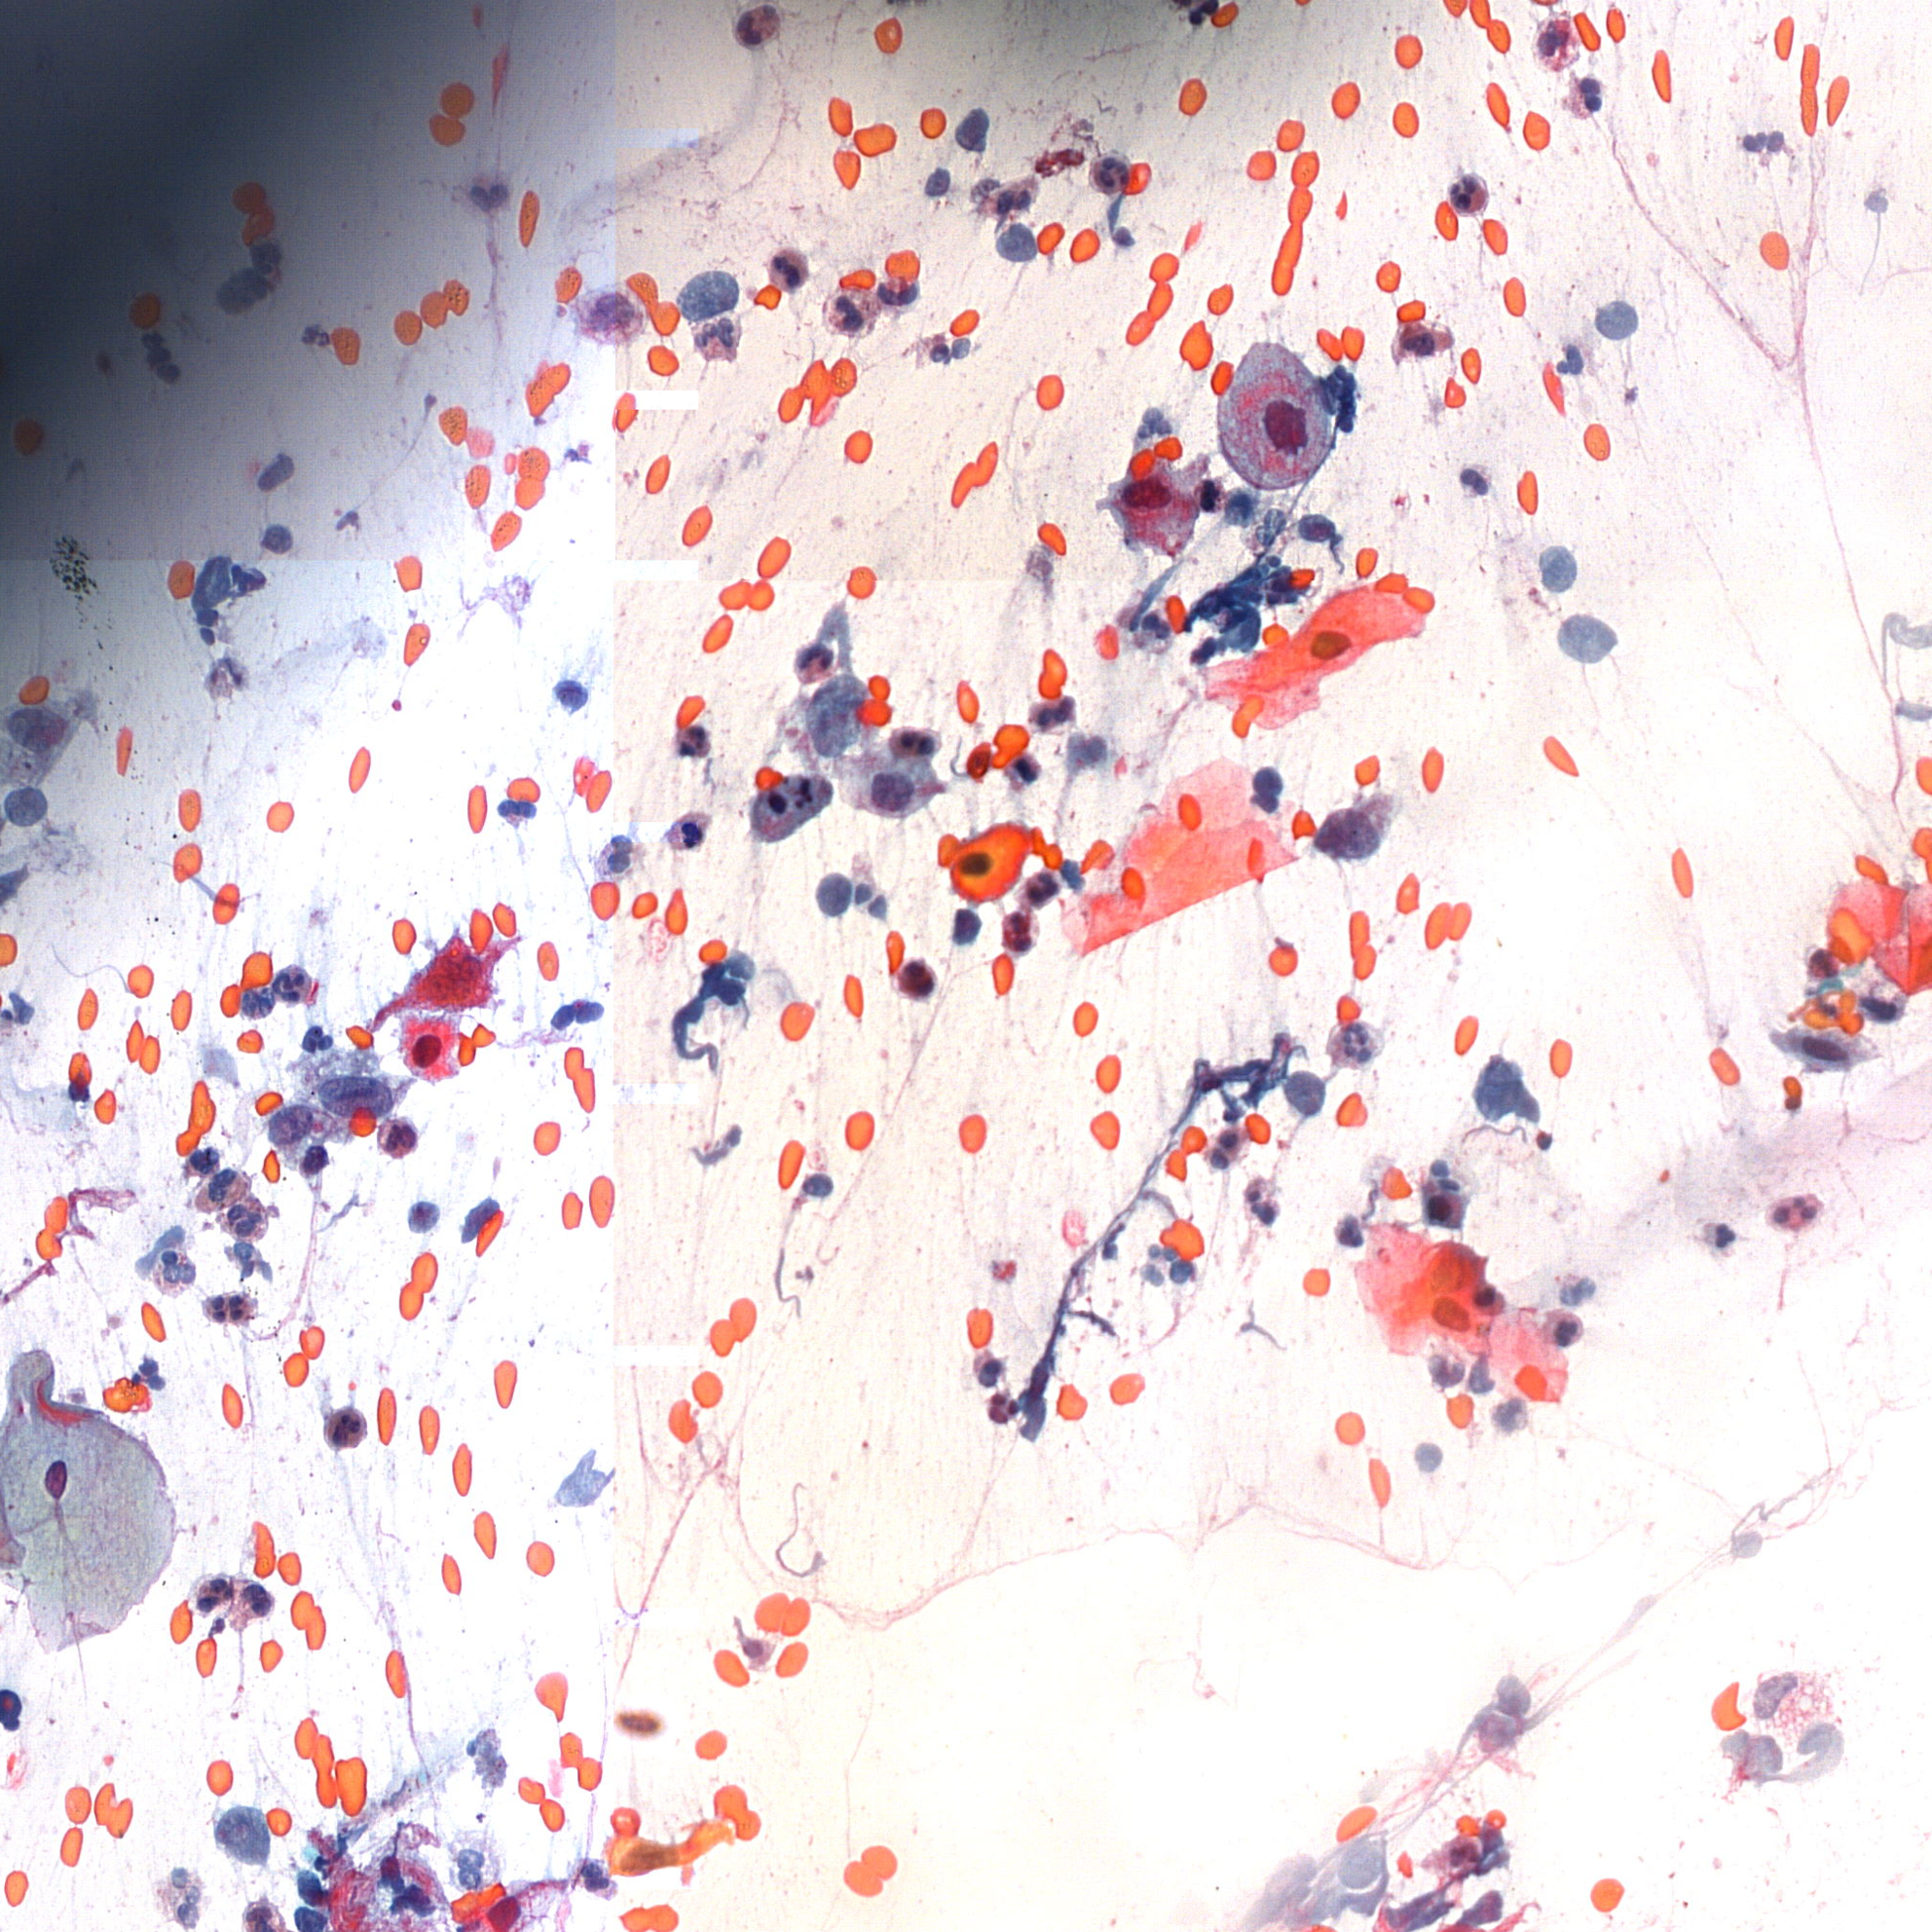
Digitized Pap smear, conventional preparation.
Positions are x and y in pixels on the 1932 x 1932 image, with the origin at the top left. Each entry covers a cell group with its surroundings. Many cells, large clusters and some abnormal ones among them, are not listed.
Abnormal cells (epithelial cell abnormality) at x=1281, y=421
Abnormal cells (epithelial cell abnormality) at x=325, y=1113
Abnormal cells (epithelial cell abnormality) at x=1462, y=1317
Negative for intraepithelial lesion or malignancy (NILM) at x=87, y=1475